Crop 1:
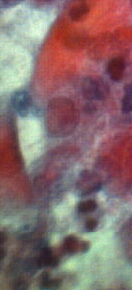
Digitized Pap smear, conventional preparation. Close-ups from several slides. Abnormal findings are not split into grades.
Screening result: not suitable for evaluation
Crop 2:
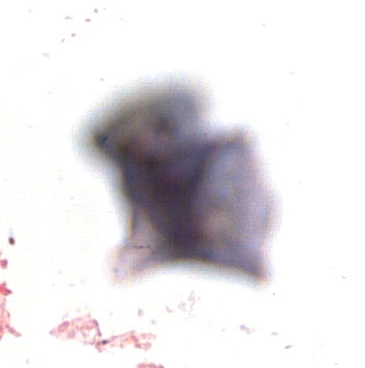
Screening result: not suitable for evaluation
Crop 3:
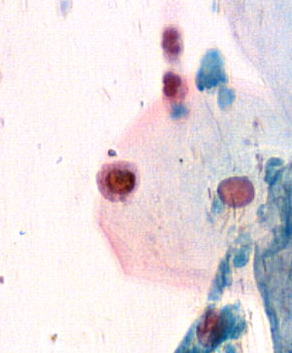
Screening result: negative for intraepithelial lesion or malignancy (NILM)
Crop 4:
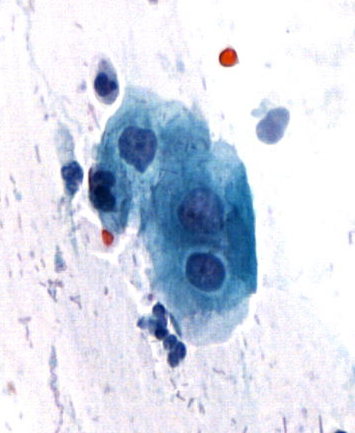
Screening result: abnormal epithelial cells
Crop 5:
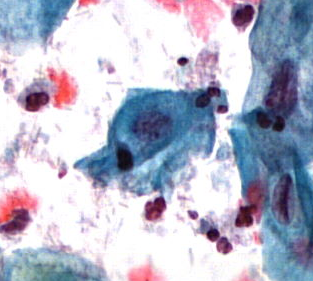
Screening result: negative for intraepithelial lesion or malignancy (NILM)